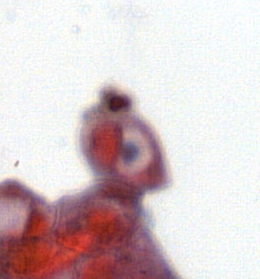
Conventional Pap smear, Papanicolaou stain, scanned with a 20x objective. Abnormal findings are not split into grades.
Classified as abnormal epithelial cells.